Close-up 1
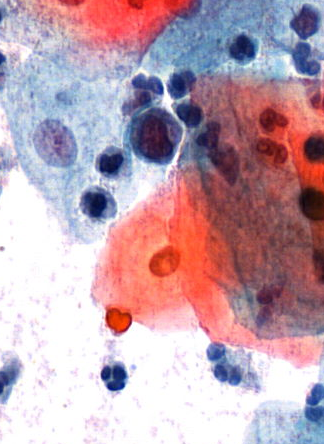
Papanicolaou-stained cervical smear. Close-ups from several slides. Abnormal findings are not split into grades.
Classified as abnormal epithelial cells.
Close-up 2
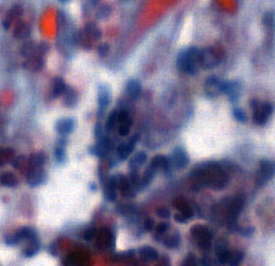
Classified as not suitable for evaluation.
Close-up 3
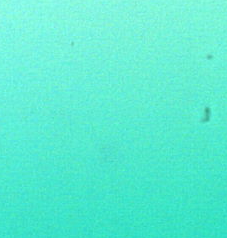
Read as not suitable for evaluation.
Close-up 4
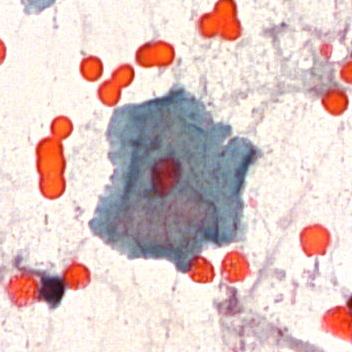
Normal cells (NILM).
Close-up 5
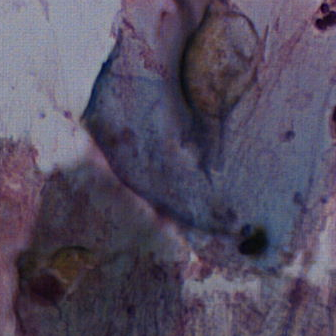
Seen here: not suitable for evaluation.
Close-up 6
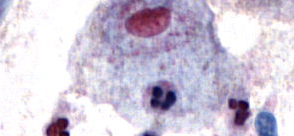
Seen here: abnormal epithelial cells.
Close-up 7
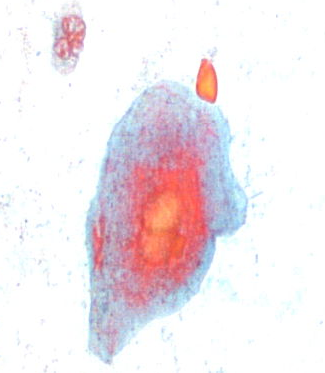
Not suitable for evaluation.
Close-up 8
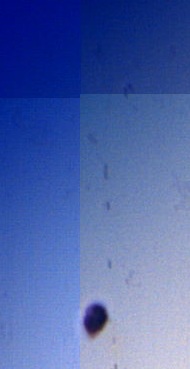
Not suitable for evaluation.